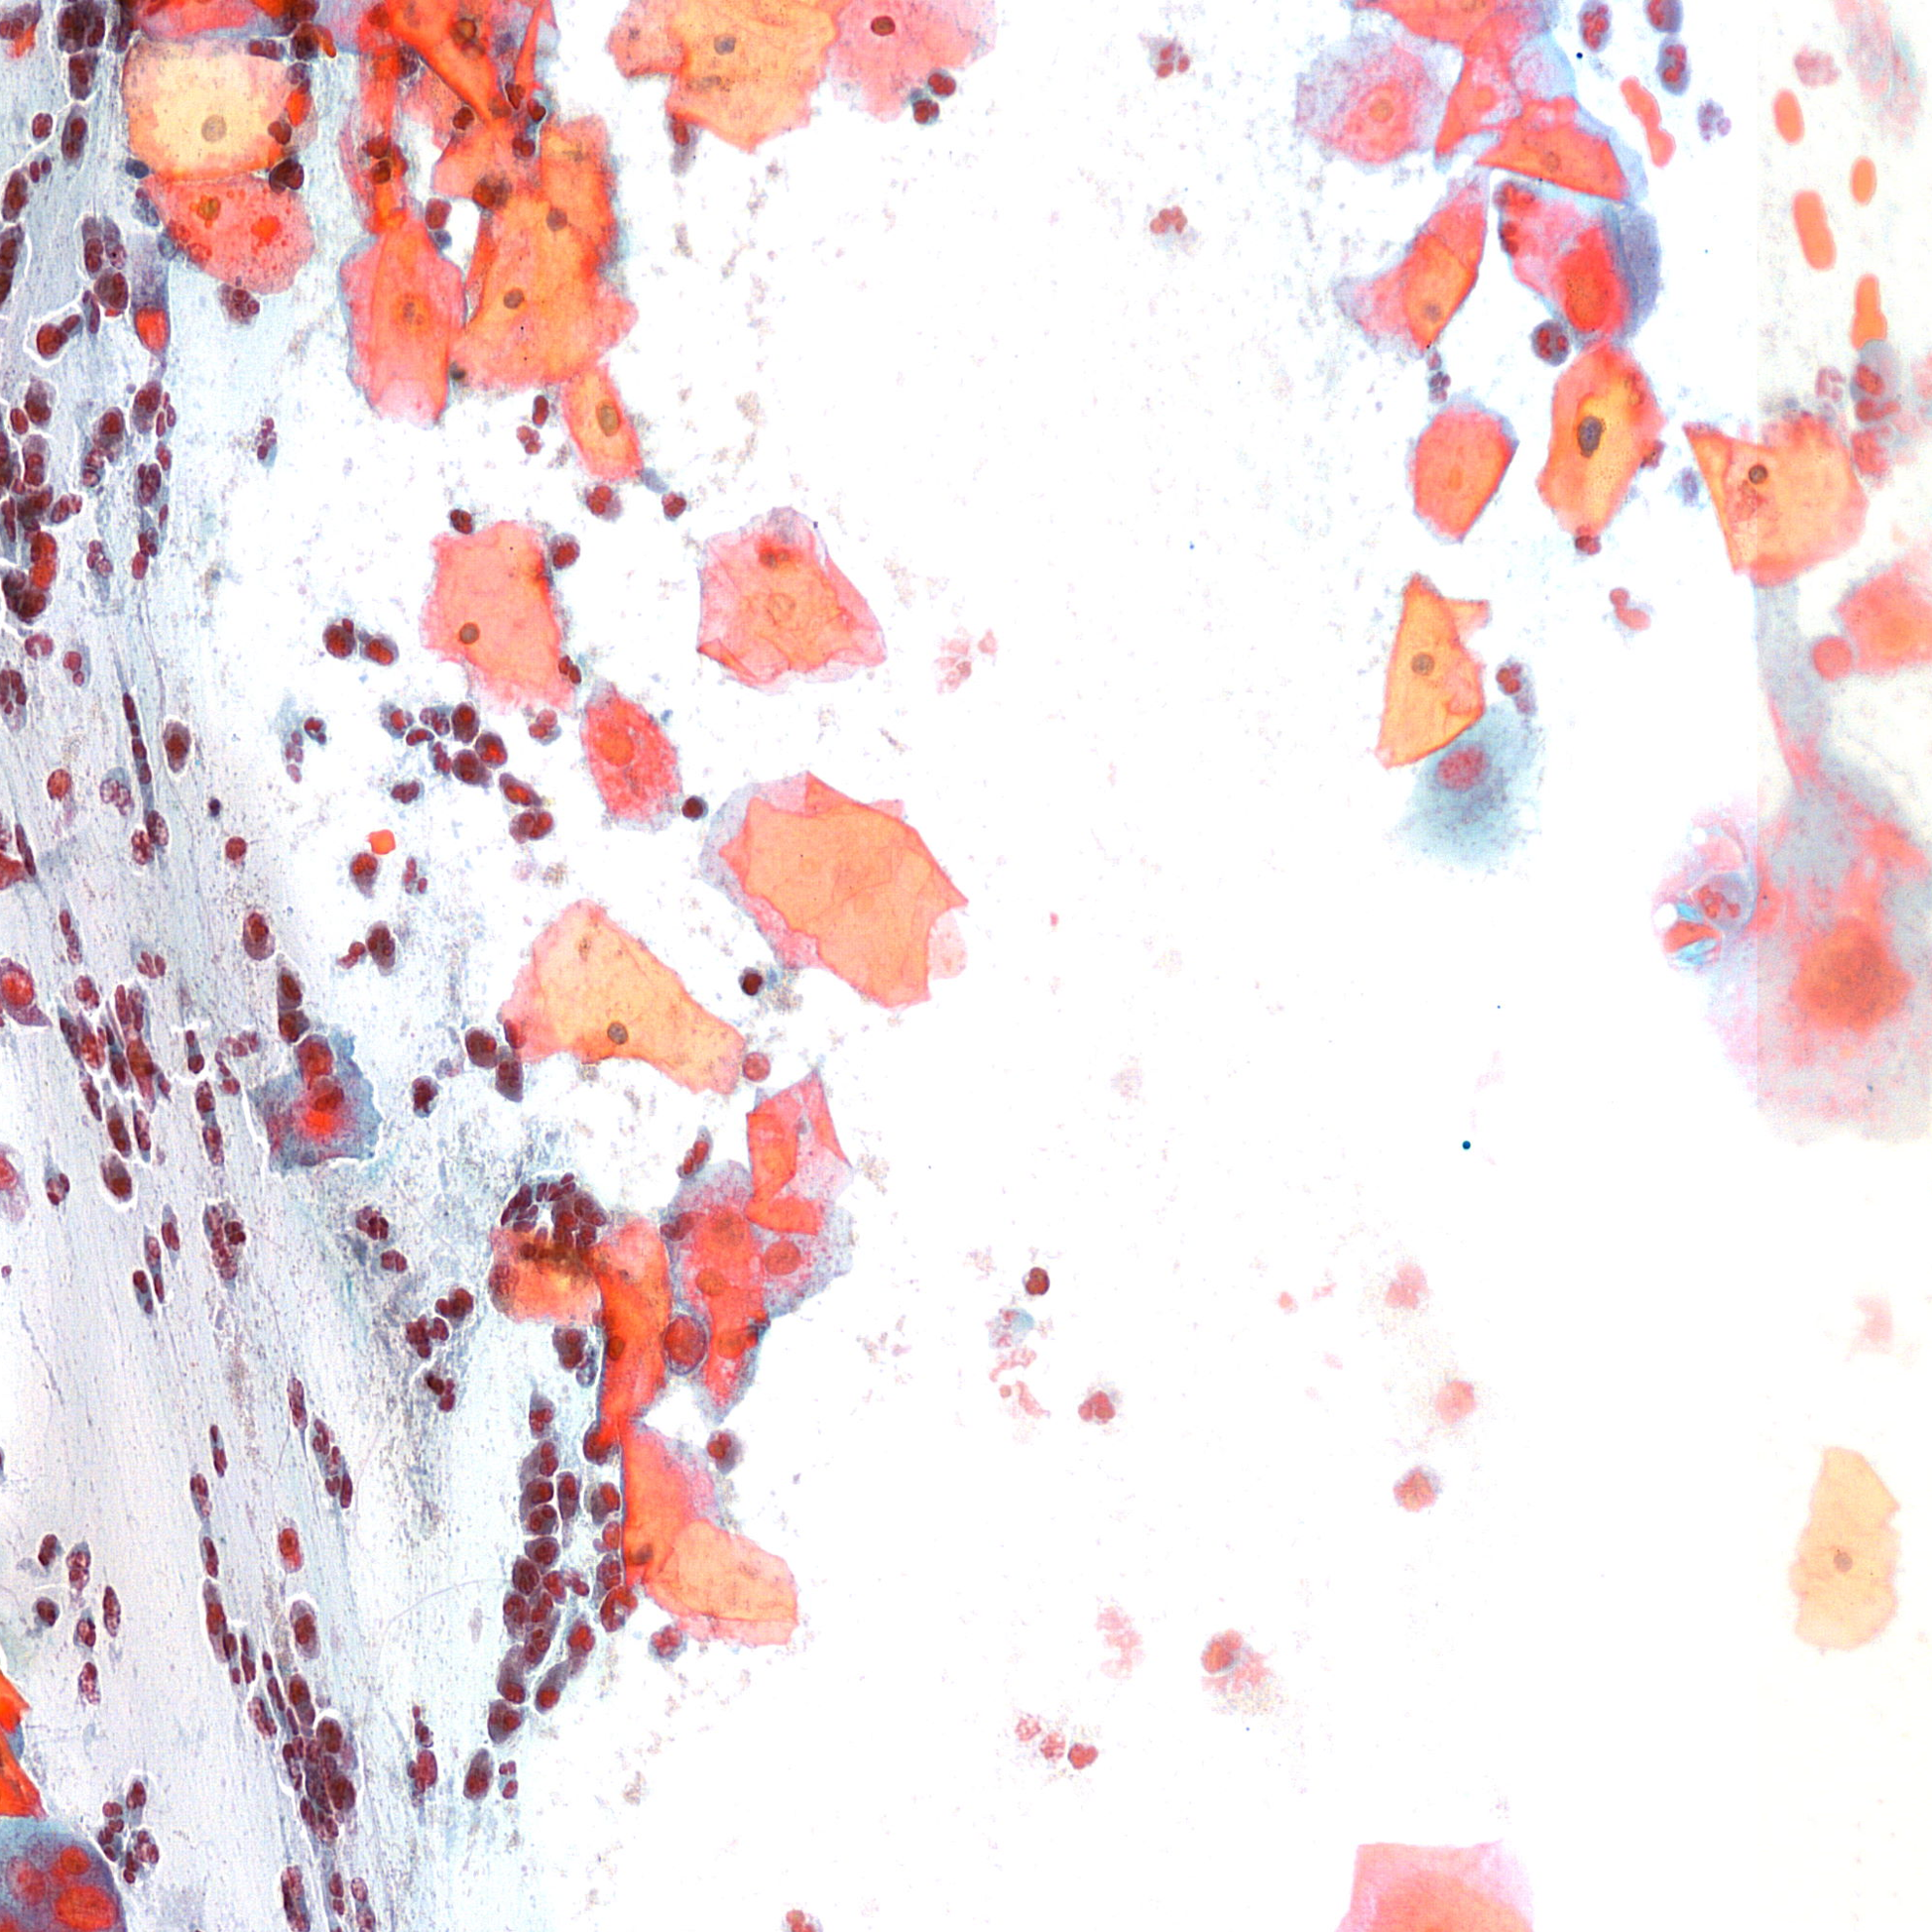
Digitized Pap smear, conventional preparation.
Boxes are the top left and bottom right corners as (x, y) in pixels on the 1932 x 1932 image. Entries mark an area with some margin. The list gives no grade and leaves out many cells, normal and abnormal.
1. Not suitable for evaluation: (1274, 0), (1638, 151)
2. Not suitable for evaluation: (1749, 474), (1932, 787)
3. Not suitable for evaluation: (1261, 1747), (1588, 1932)